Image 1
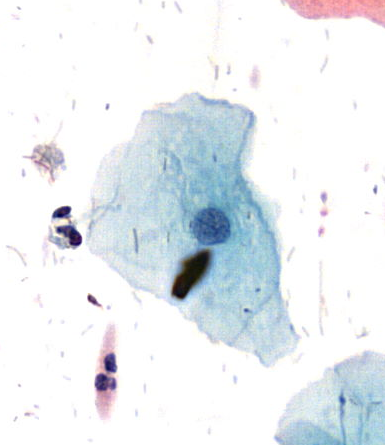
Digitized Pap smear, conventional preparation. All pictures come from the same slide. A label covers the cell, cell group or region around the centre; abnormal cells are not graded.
{"screening_result": "normal cells (NILM)"}
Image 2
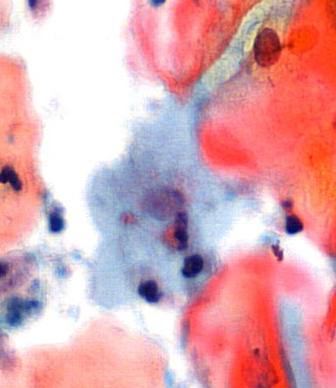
{"screening_result": "not interpretable"}
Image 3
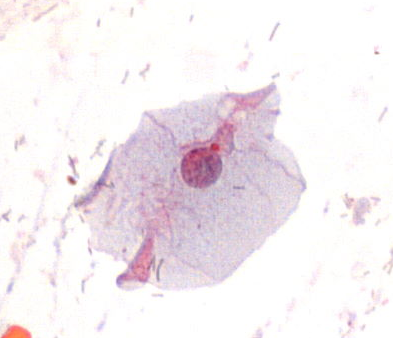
{"screening_result": "normal cells (NILM)"}
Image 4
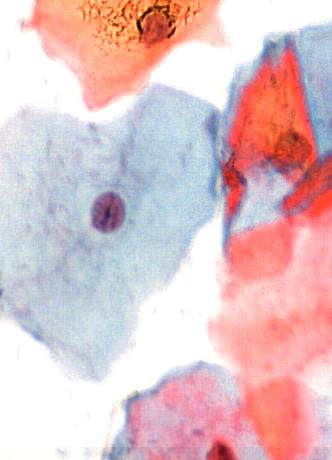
{"screening_result": "normal cells (NILM)"}
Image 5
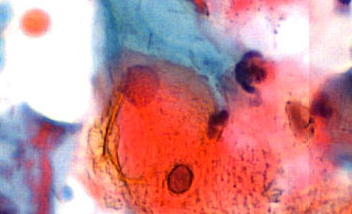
{"screening_result": "not interpretable"}